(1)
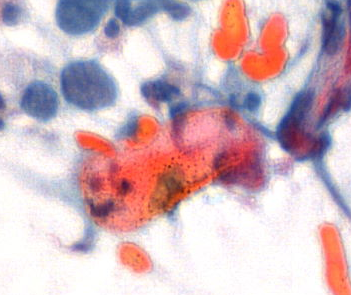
Cervical cytology (conventional smear), Papanicolaou stain.
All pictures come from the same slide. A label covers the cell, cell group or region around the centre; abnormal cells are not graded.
Seen here: epithelial cell abnormality.
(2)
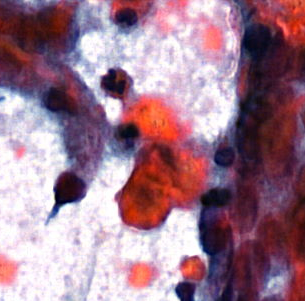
Seen here: epithelial cell abnormality.
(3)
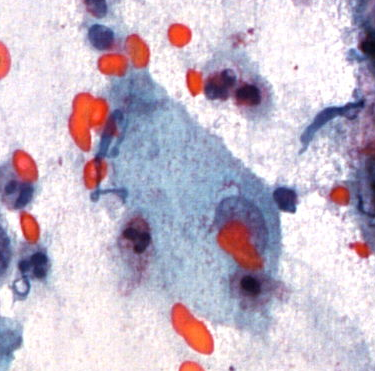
Read as normal, NILM.